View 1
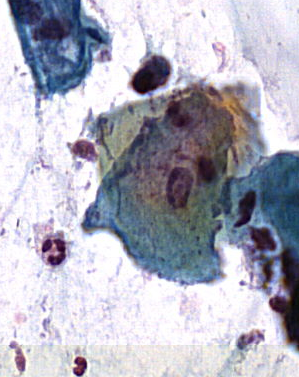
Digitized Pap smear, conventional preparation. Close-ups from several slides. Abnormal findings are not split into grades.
Screening result: normal cells (NILM)
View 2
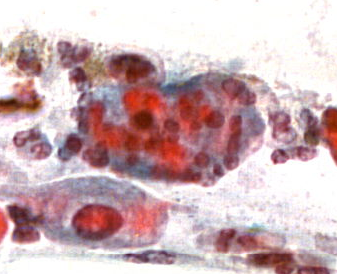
Screening result: epithelial cell abnormality
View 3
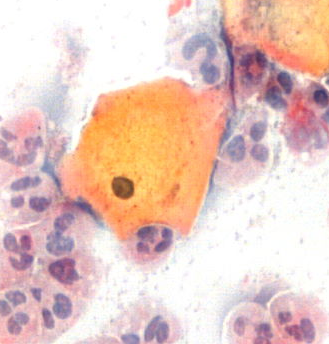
Screening result: normal cells (NILM)
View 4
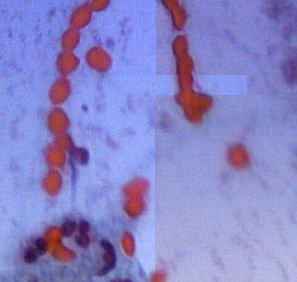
Screening result: not interpretable
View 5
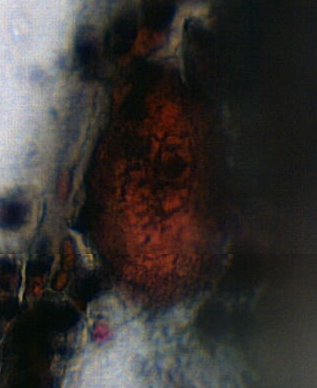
Screening result: not interpretable
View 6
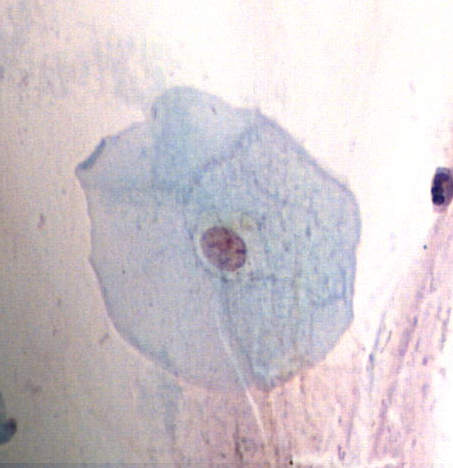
Screening result: normal cells (NILM)
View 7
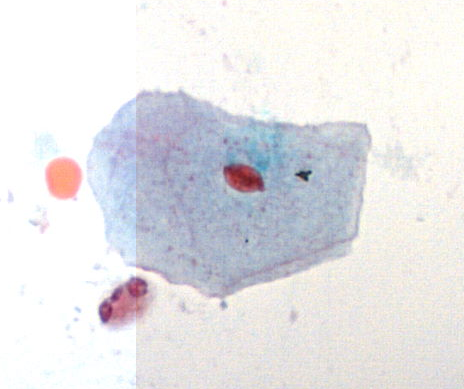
Screening result: normal cells (NILM)
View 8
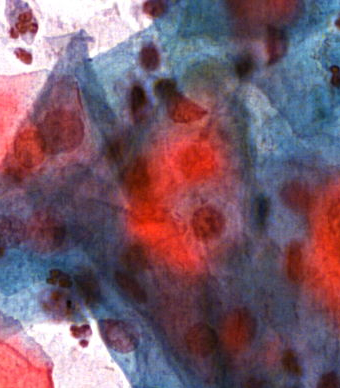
Screening result: normal cells (NILM)